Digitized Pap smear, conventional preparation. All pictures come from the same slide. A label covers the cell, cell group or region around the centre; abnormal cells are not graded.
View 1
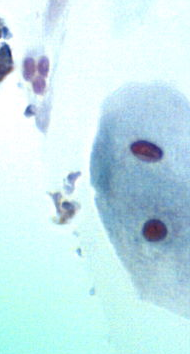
Read as negative for intraepithelial lesion or malignancy (NILM).
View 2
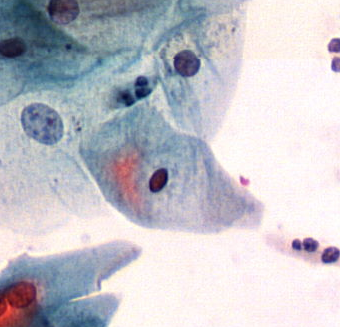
Seen here: negative for intraepithelial lesion or malignancy (NILM).
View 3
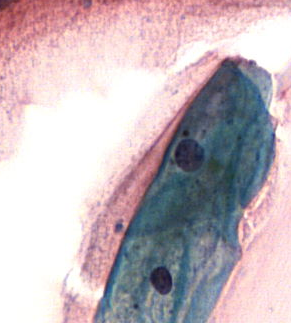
Interpretation: negative for intraepithelial lesion or malignancy (NILM).